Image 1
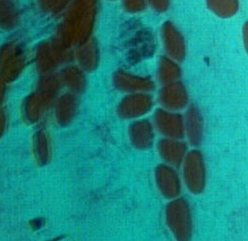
Conventional Pap smear, Papanicolaou stain, scanned with a 20x objective.
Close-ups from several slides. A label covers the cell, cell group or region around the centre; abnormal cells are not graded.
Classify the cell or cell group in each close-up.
Classified as not suitable for evaluation.
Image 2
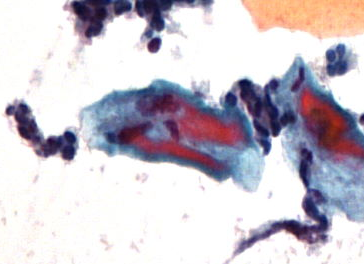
Interpretation: not suitable for evaluation.
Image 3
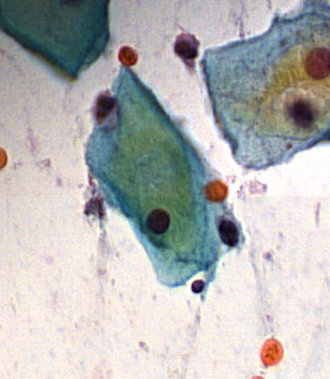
Read as normal cells (NILM).
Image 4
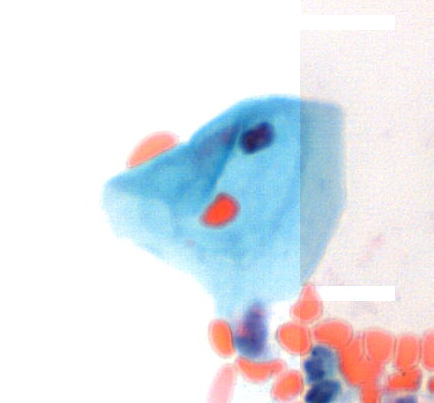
Read as normal cells (NILM).